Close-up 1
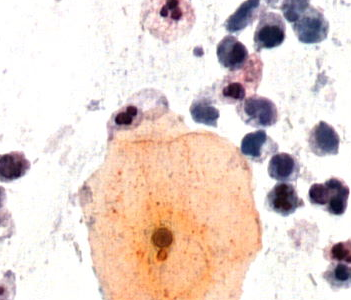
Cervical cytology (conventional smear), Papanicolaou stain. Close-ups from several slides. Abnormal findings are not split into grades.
Classified as normal, NILM.
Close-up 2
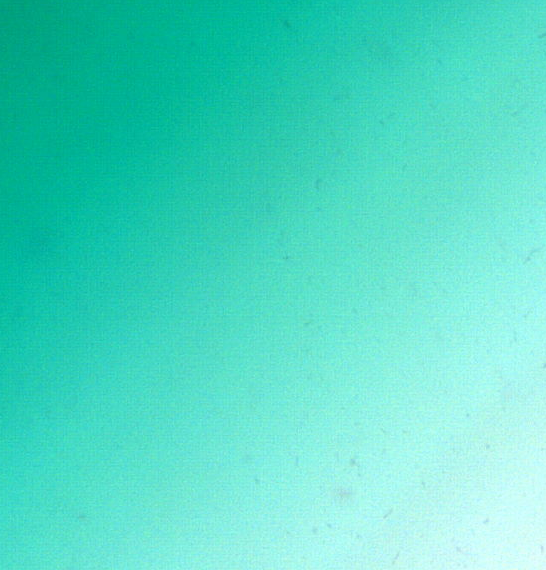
Unsuitable for assessment.
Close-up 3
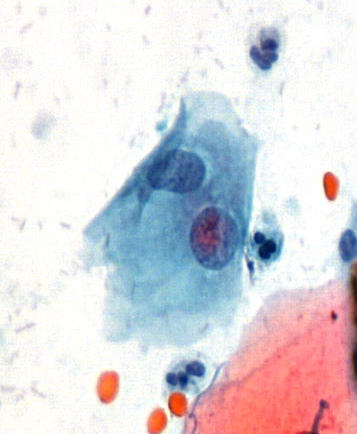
Classified as abnormal epithelial cells.
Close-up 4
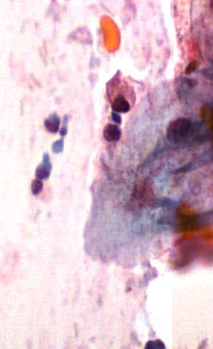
Interpretation: unsuitable for assessment.